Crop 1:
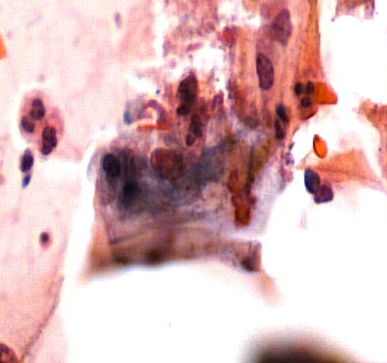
Cervical cytology (conventional smear), Papanicolaou stain.
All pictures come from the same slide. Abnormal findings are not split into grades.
Read as not suitable for evaluation.
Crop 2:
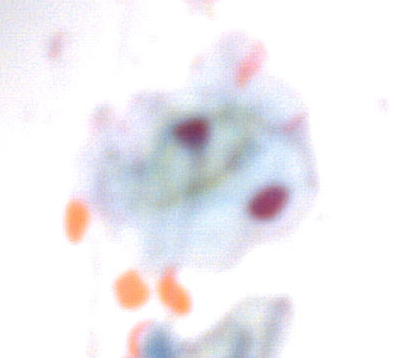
Read as not suitable for evaluation.
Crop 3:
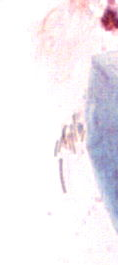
Interpretation: not suitable for evaluation.
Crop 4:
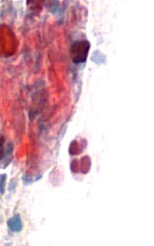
Classified as not suitable for evaluation.